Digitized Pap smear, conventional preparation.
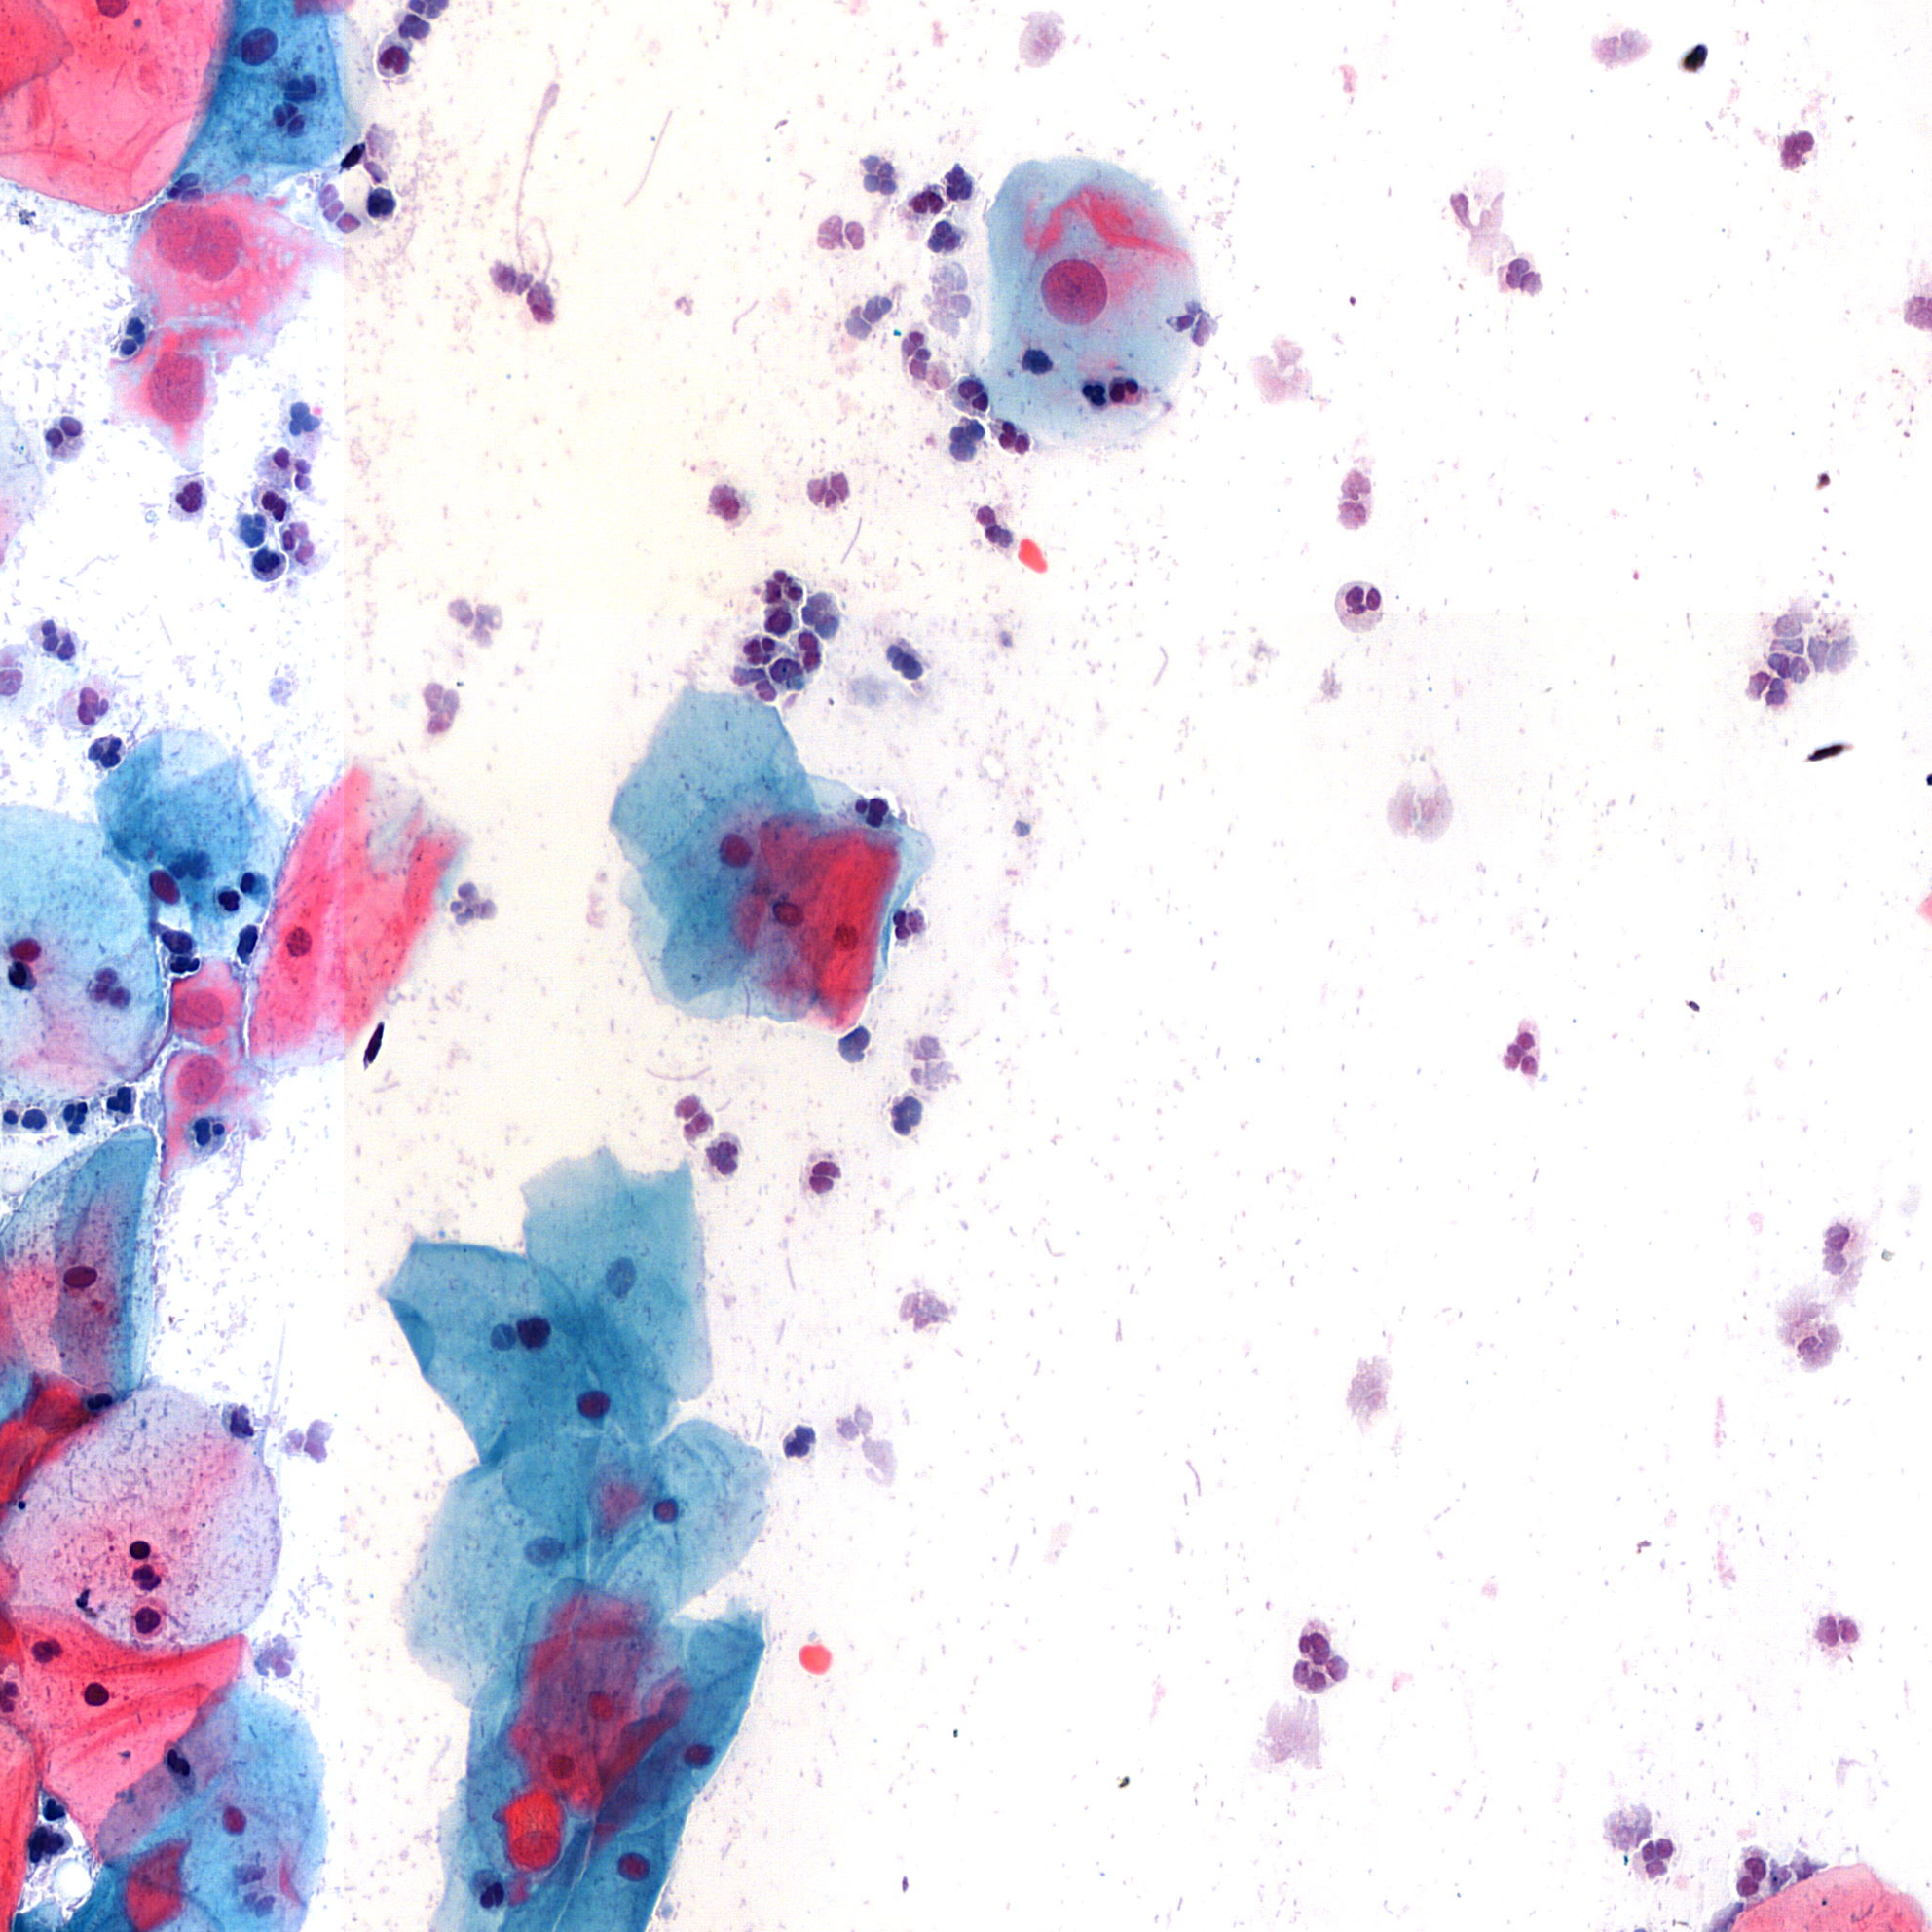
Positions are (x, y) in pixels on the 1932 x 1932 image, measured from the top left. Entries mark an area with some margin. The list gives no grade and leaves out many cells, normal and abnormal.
1. Epithelial cell abnormality: (223, 145)
2. Epithelial cell abnormality: (1088, 295)
3. No epithelial abnormality (NILM): (759, 855)
4. No epithelial abnormality (NILM): (180, 1468)